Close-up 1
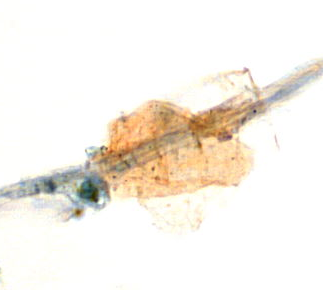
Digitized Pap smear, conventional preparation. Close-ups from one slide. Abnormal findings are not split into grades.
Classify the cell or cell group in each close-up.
Interpretation: not interpretable.
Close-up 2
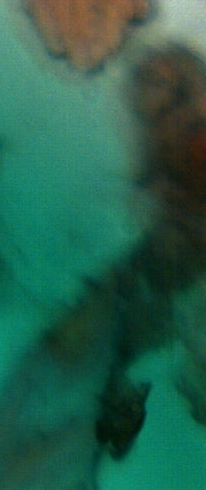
Interpretation: not interpretable.
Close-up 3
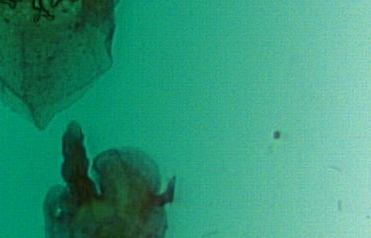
Interpretation: not interpretable.